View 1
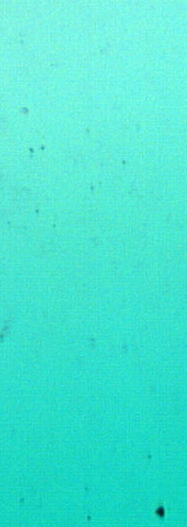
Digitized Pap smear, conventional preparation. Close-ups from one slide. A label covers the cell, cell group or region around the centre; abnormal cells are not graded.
Seen here: unsuitable for assessment.
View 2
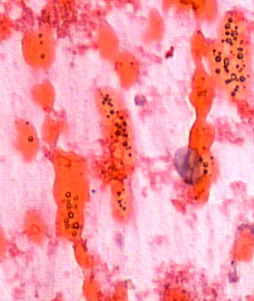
Interpretation: unsuitable for assessment.
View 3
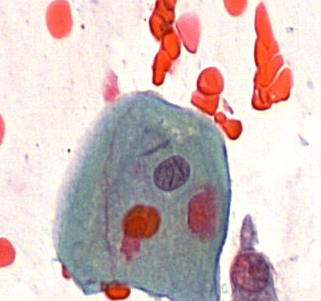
Seen here: no epithelial abnormality (NILM).
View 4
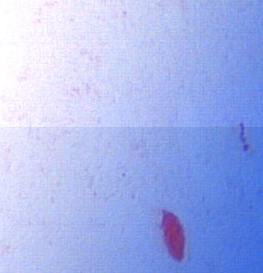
Classified as unsuitable for assessment.
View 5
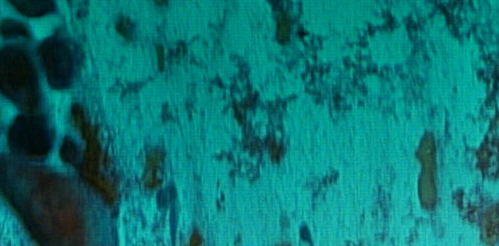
Seen here: unsuitable for assessment.